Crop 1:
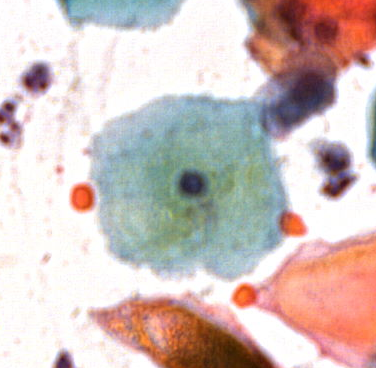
Cervical cytology (conventional smear), Papanicolaou stain.
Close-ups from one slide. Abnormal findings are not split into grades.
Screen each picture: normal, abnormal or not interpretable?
Interpretation: negative for intraepithelial lesion or malignancy (NILM).
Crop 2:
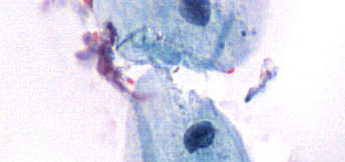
Abnormal epithelial cells.
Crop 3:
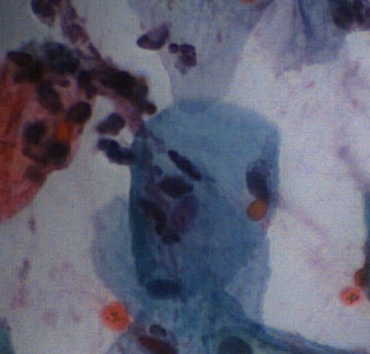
Interpretation: negative for intraepithelial lesion or malignancy (NILM).
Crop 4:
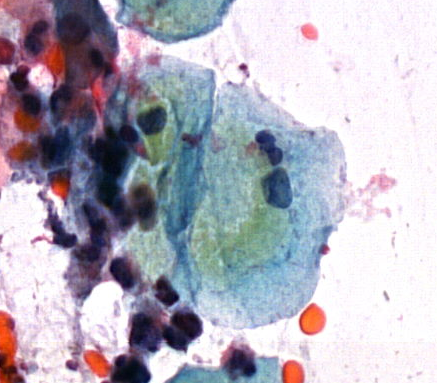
Classified as negative for intraepithelial lesion or malignancy (NILM).